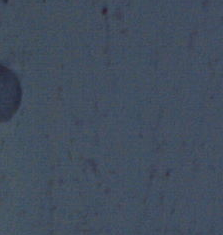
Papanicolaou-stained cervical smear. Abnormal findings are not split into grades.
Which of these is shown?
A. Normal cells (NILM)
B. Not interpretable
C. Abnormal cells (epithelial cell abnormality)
B. Not interpretable